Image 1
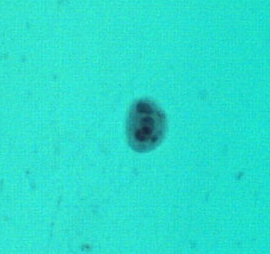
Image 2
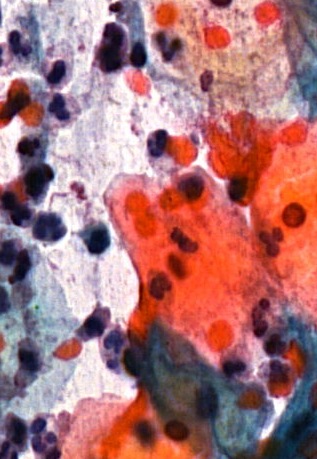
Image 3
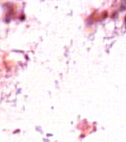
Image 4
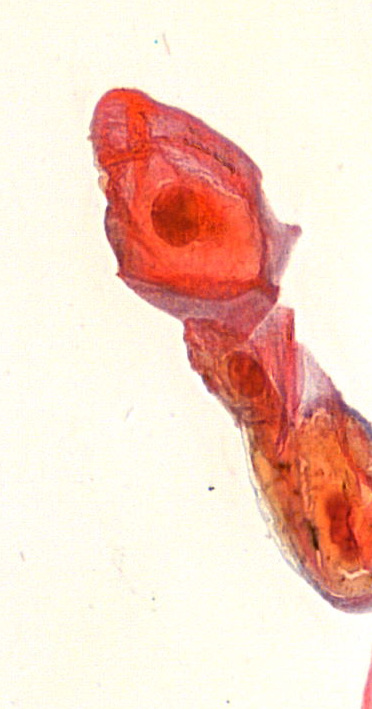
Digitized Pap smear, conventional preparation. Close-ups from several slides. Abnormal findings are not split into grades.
Image 1: not interpretable
Image 2: no epithelial abnormality (NILM)
Image 3: not interpretable
Image 4: abnormal epithelial cells